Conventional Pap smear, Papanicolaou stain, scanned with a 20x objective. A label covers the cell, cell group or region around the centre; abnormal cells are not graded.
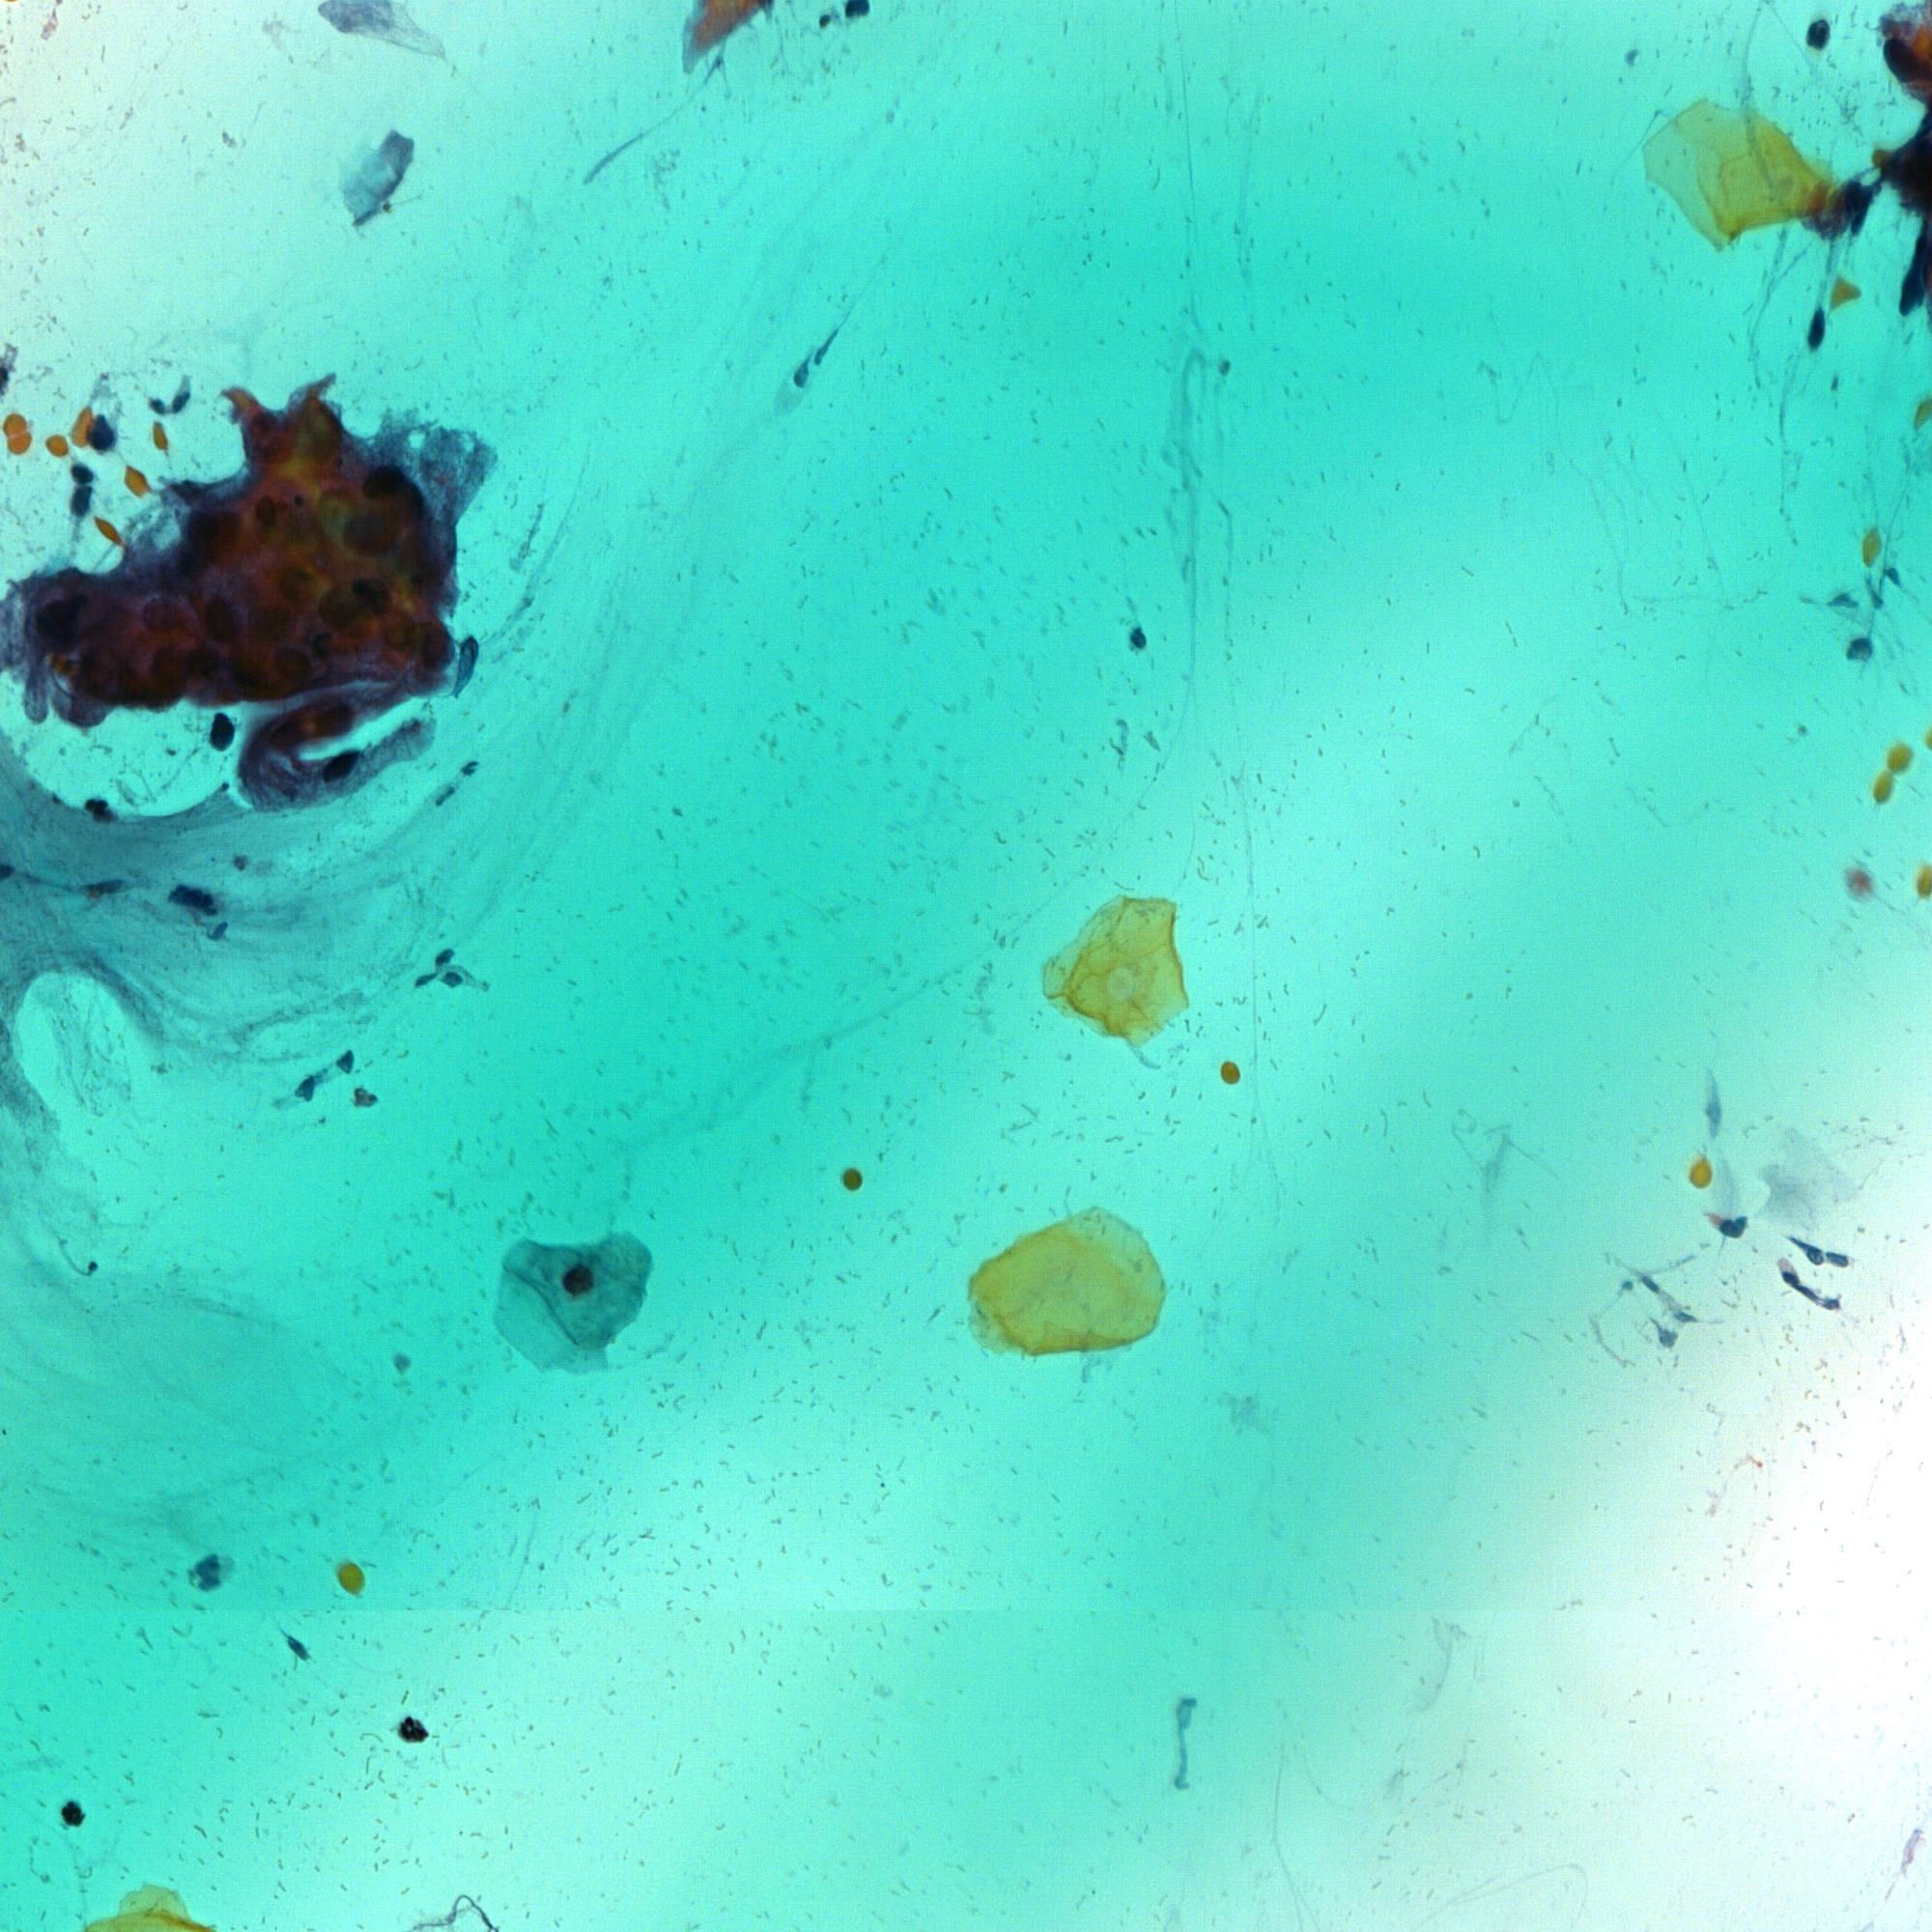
Screening result: unsuitable for assessment